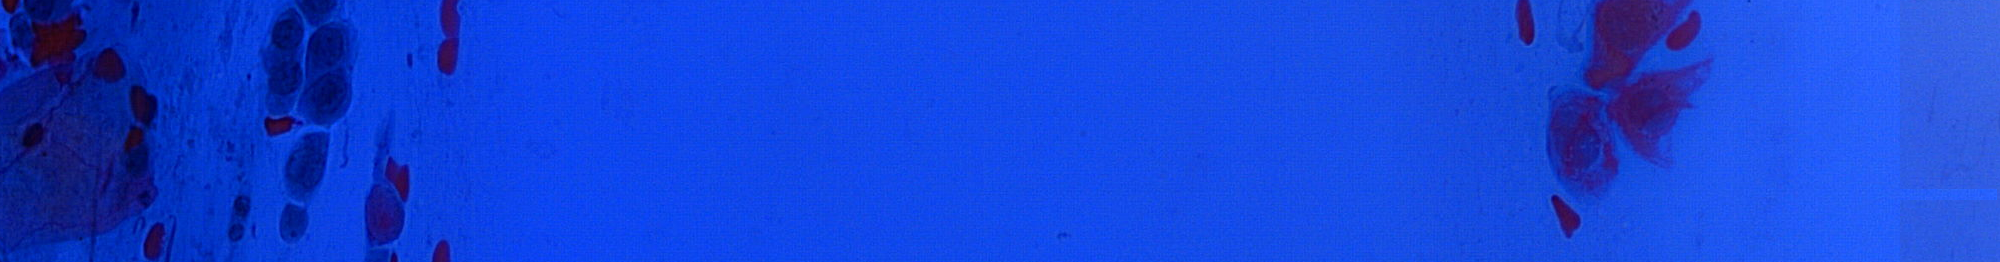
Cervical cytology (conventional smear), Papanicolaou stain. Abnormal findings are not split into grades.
Screening result: not interpretable